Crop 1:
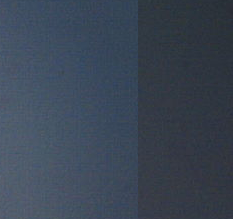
Cervical cytology (conventional smear), Papanicolaou stain.
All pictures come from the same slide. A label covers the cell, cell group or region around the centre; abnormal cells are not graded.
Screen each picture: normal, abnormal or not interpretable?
Not suitable for evaluation.
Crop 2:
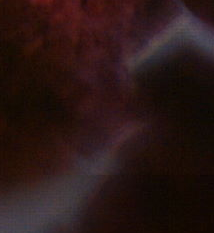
Not suitable for evaluation.
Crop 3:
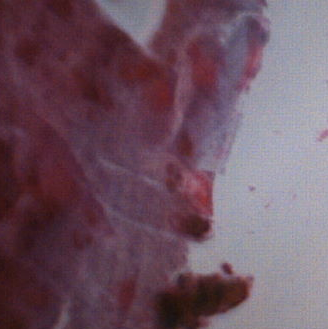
Classified as not suitable for evaluation.
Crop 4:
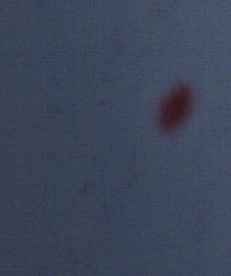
Classified as not suitable for evaluation.
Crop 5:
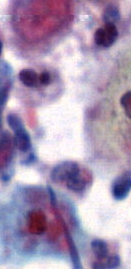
Seen here: not suitable for evaluation.
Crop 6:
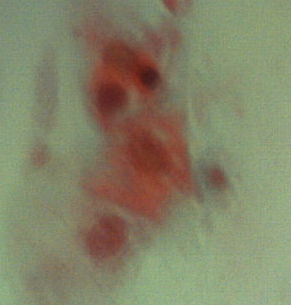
Seen here: not suitable for evaluation.